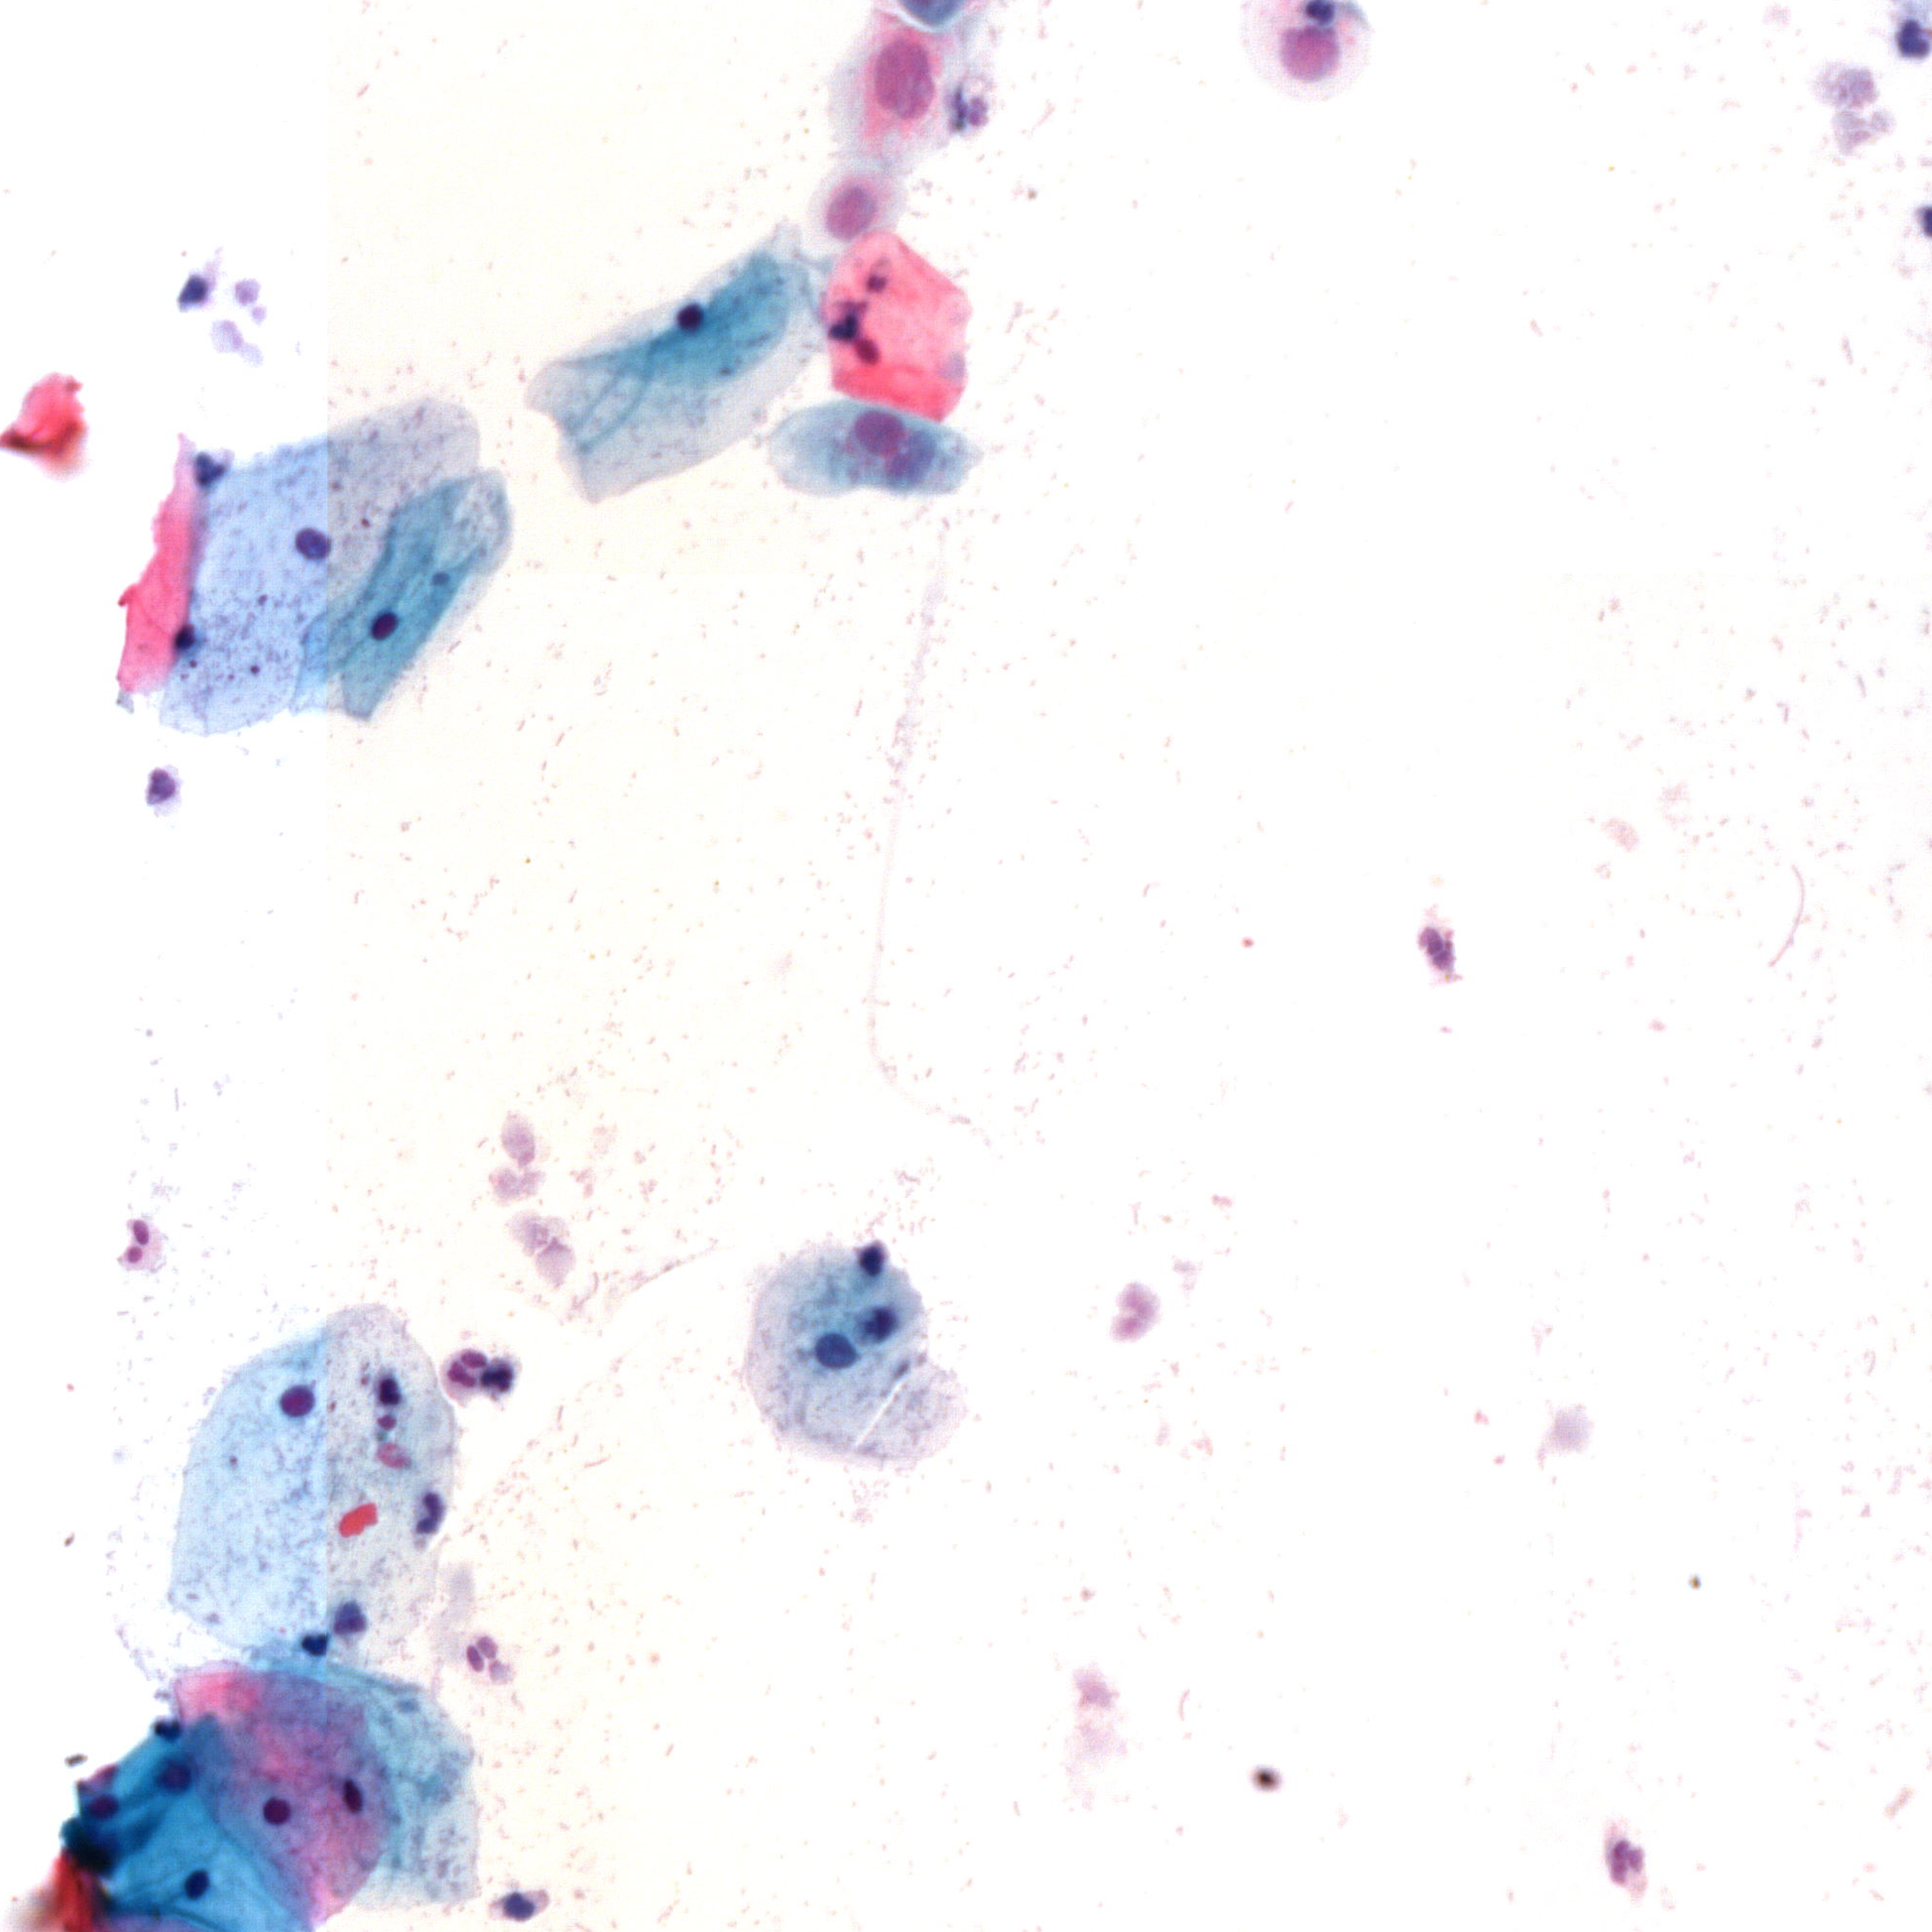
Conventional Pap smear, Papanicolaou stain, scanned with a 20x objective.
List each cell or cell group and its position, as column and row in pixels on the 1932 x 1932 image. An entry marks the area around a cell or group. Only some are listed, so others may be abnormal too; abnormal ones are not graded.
- column 911, row 19: abnormal cells (epithelial cell abnormality)
- column 851, row 1318: normal, NILM
- column 291, row 1474: normal, NILM
- column 278, row 1744: normal, NILM